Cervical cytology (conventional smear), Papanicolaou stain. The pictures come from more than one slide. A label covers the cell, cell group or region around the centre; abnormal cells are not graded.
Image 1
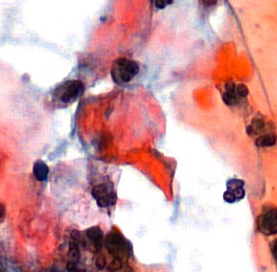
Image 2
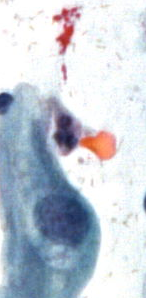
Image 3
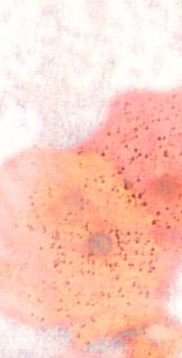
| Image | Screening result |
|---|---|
| 1 | normal cells (NILM) |
| 2 | abnormal epithelial cells |
| 3 | not suitable for evaluation |